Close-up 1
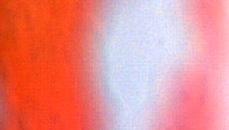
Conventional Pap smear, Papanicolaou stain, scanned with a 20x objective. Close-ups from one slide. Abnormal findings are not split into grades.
Seen here: unsuitable for assessment.
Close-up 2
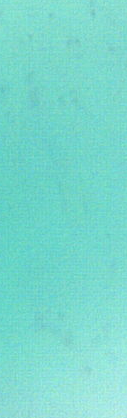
Unsuitable for assessment.
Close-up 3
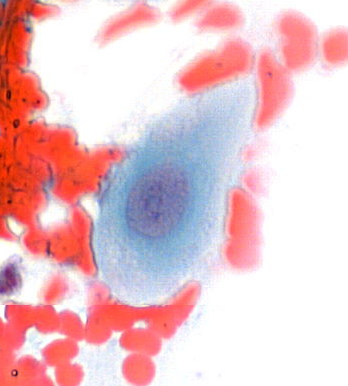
Classified as unsuitable for assessment.
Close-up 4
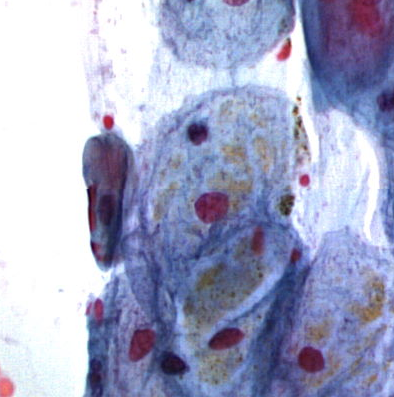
Read as normal, NILM.
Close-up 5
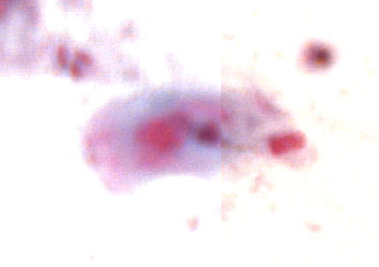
Classified as unsuitable for assessment.
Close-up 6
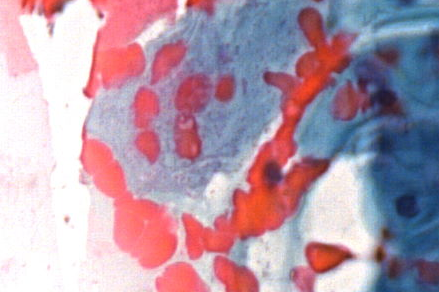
Read as unsuitable for assessment.
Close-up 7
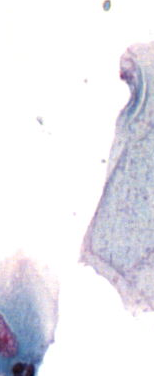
Seen here: unsuitable for assessment.
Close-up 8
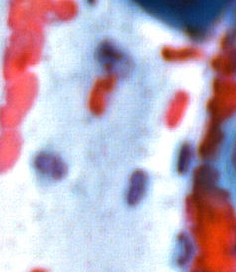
Classified as unsuitable for assessment.